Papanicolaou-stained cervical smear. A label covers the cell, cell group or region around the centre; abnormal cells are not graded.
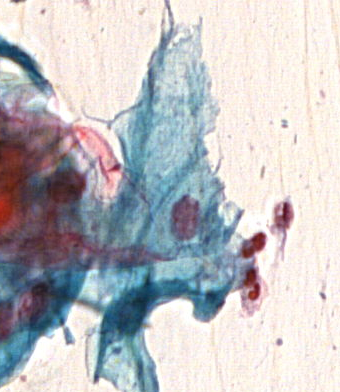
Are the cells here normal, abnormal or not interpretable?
Classified as normal, NILM.